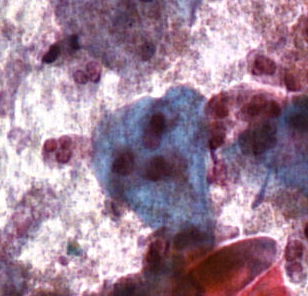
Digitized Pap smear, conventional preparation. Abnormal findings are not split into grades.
Seen here: unsuitable for assessment.